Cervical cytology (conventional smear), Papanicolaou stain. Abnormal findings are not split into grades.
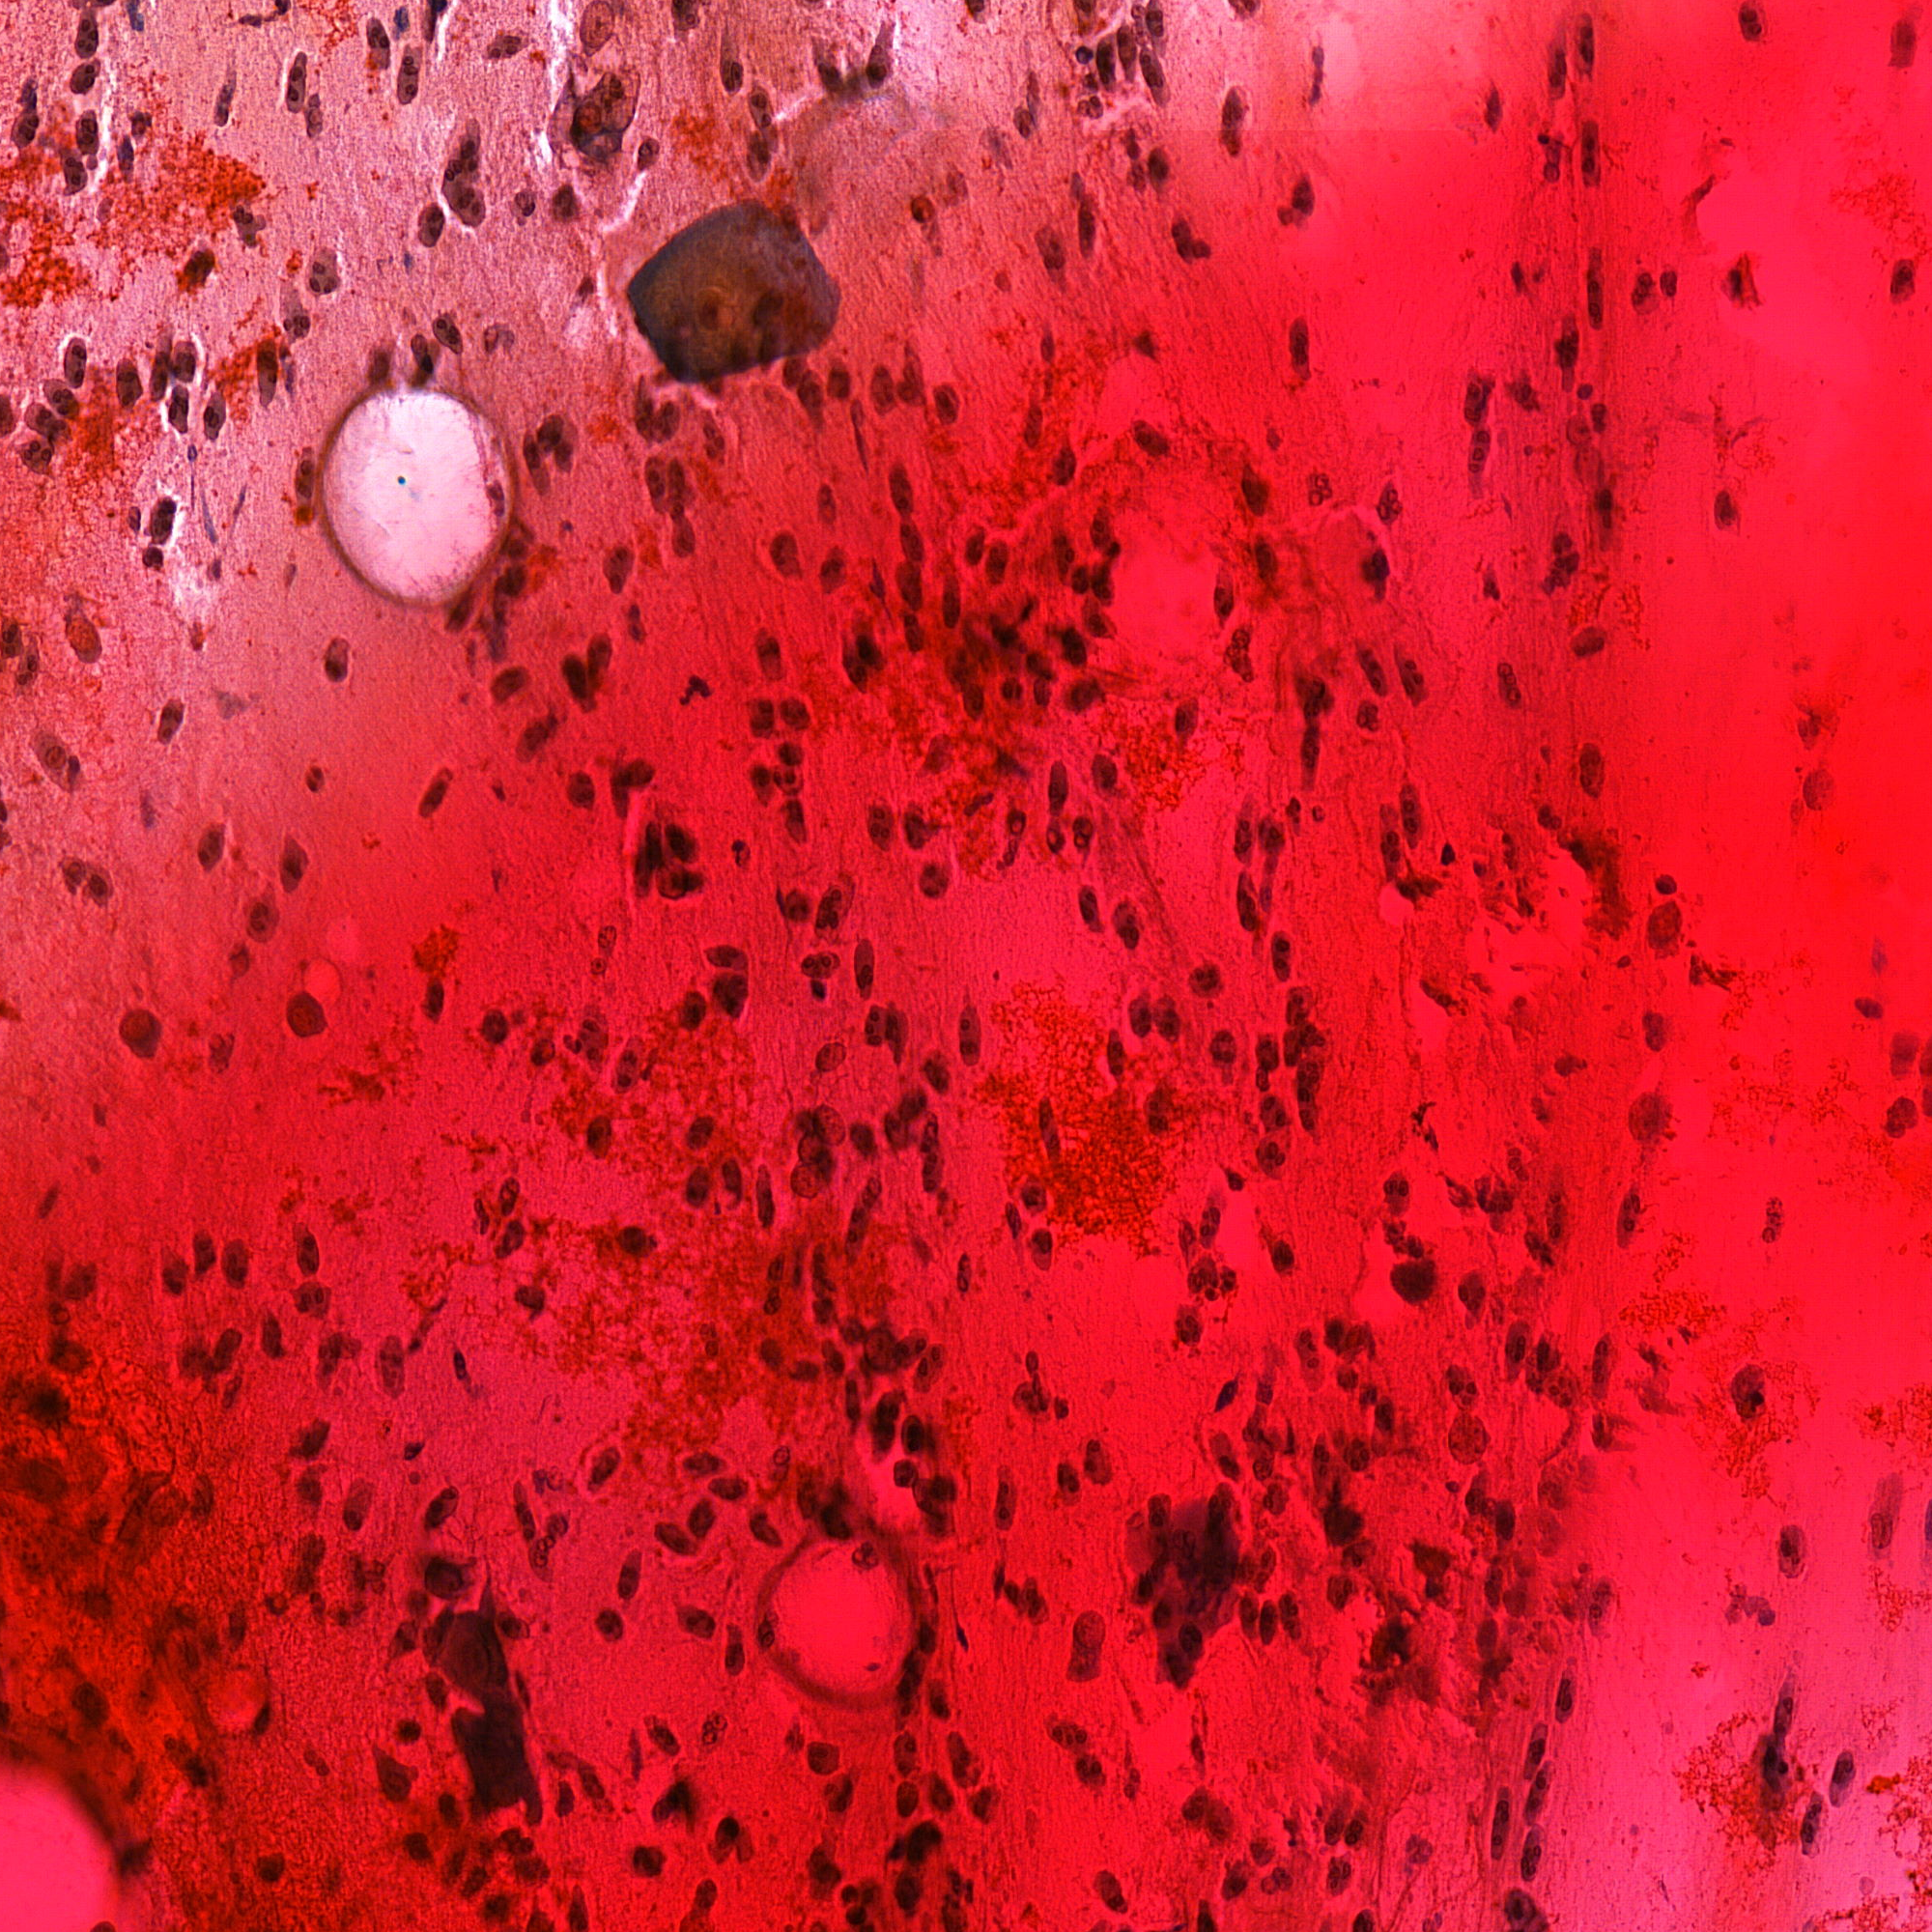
Unsuitable for assessment.